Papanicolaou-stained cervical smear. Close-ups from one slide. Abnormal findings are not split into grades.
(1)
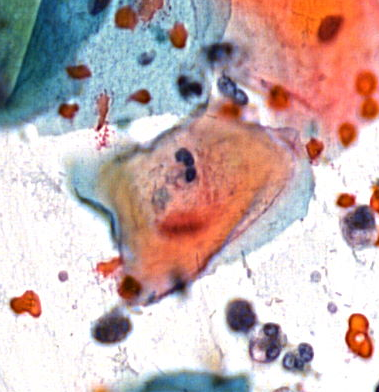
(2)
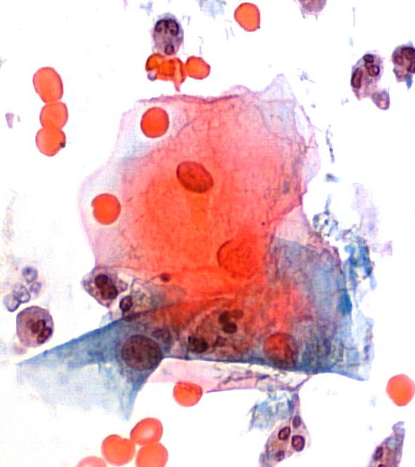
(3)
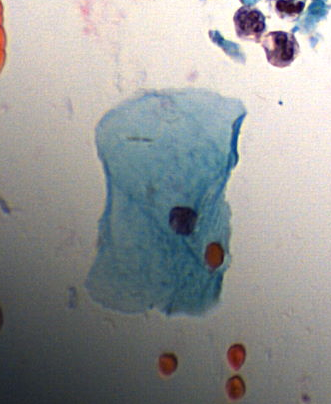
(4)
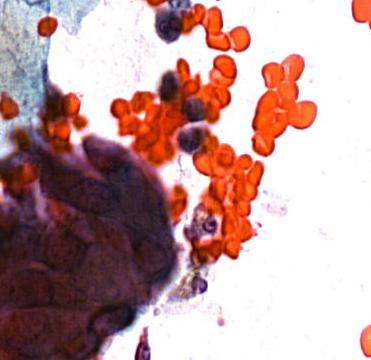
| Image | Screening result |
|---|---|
| 1 | normal, NILM |
| 2 | normal, NILM |
| 3 | normal, NILM |
| 4 | normal, NILM |